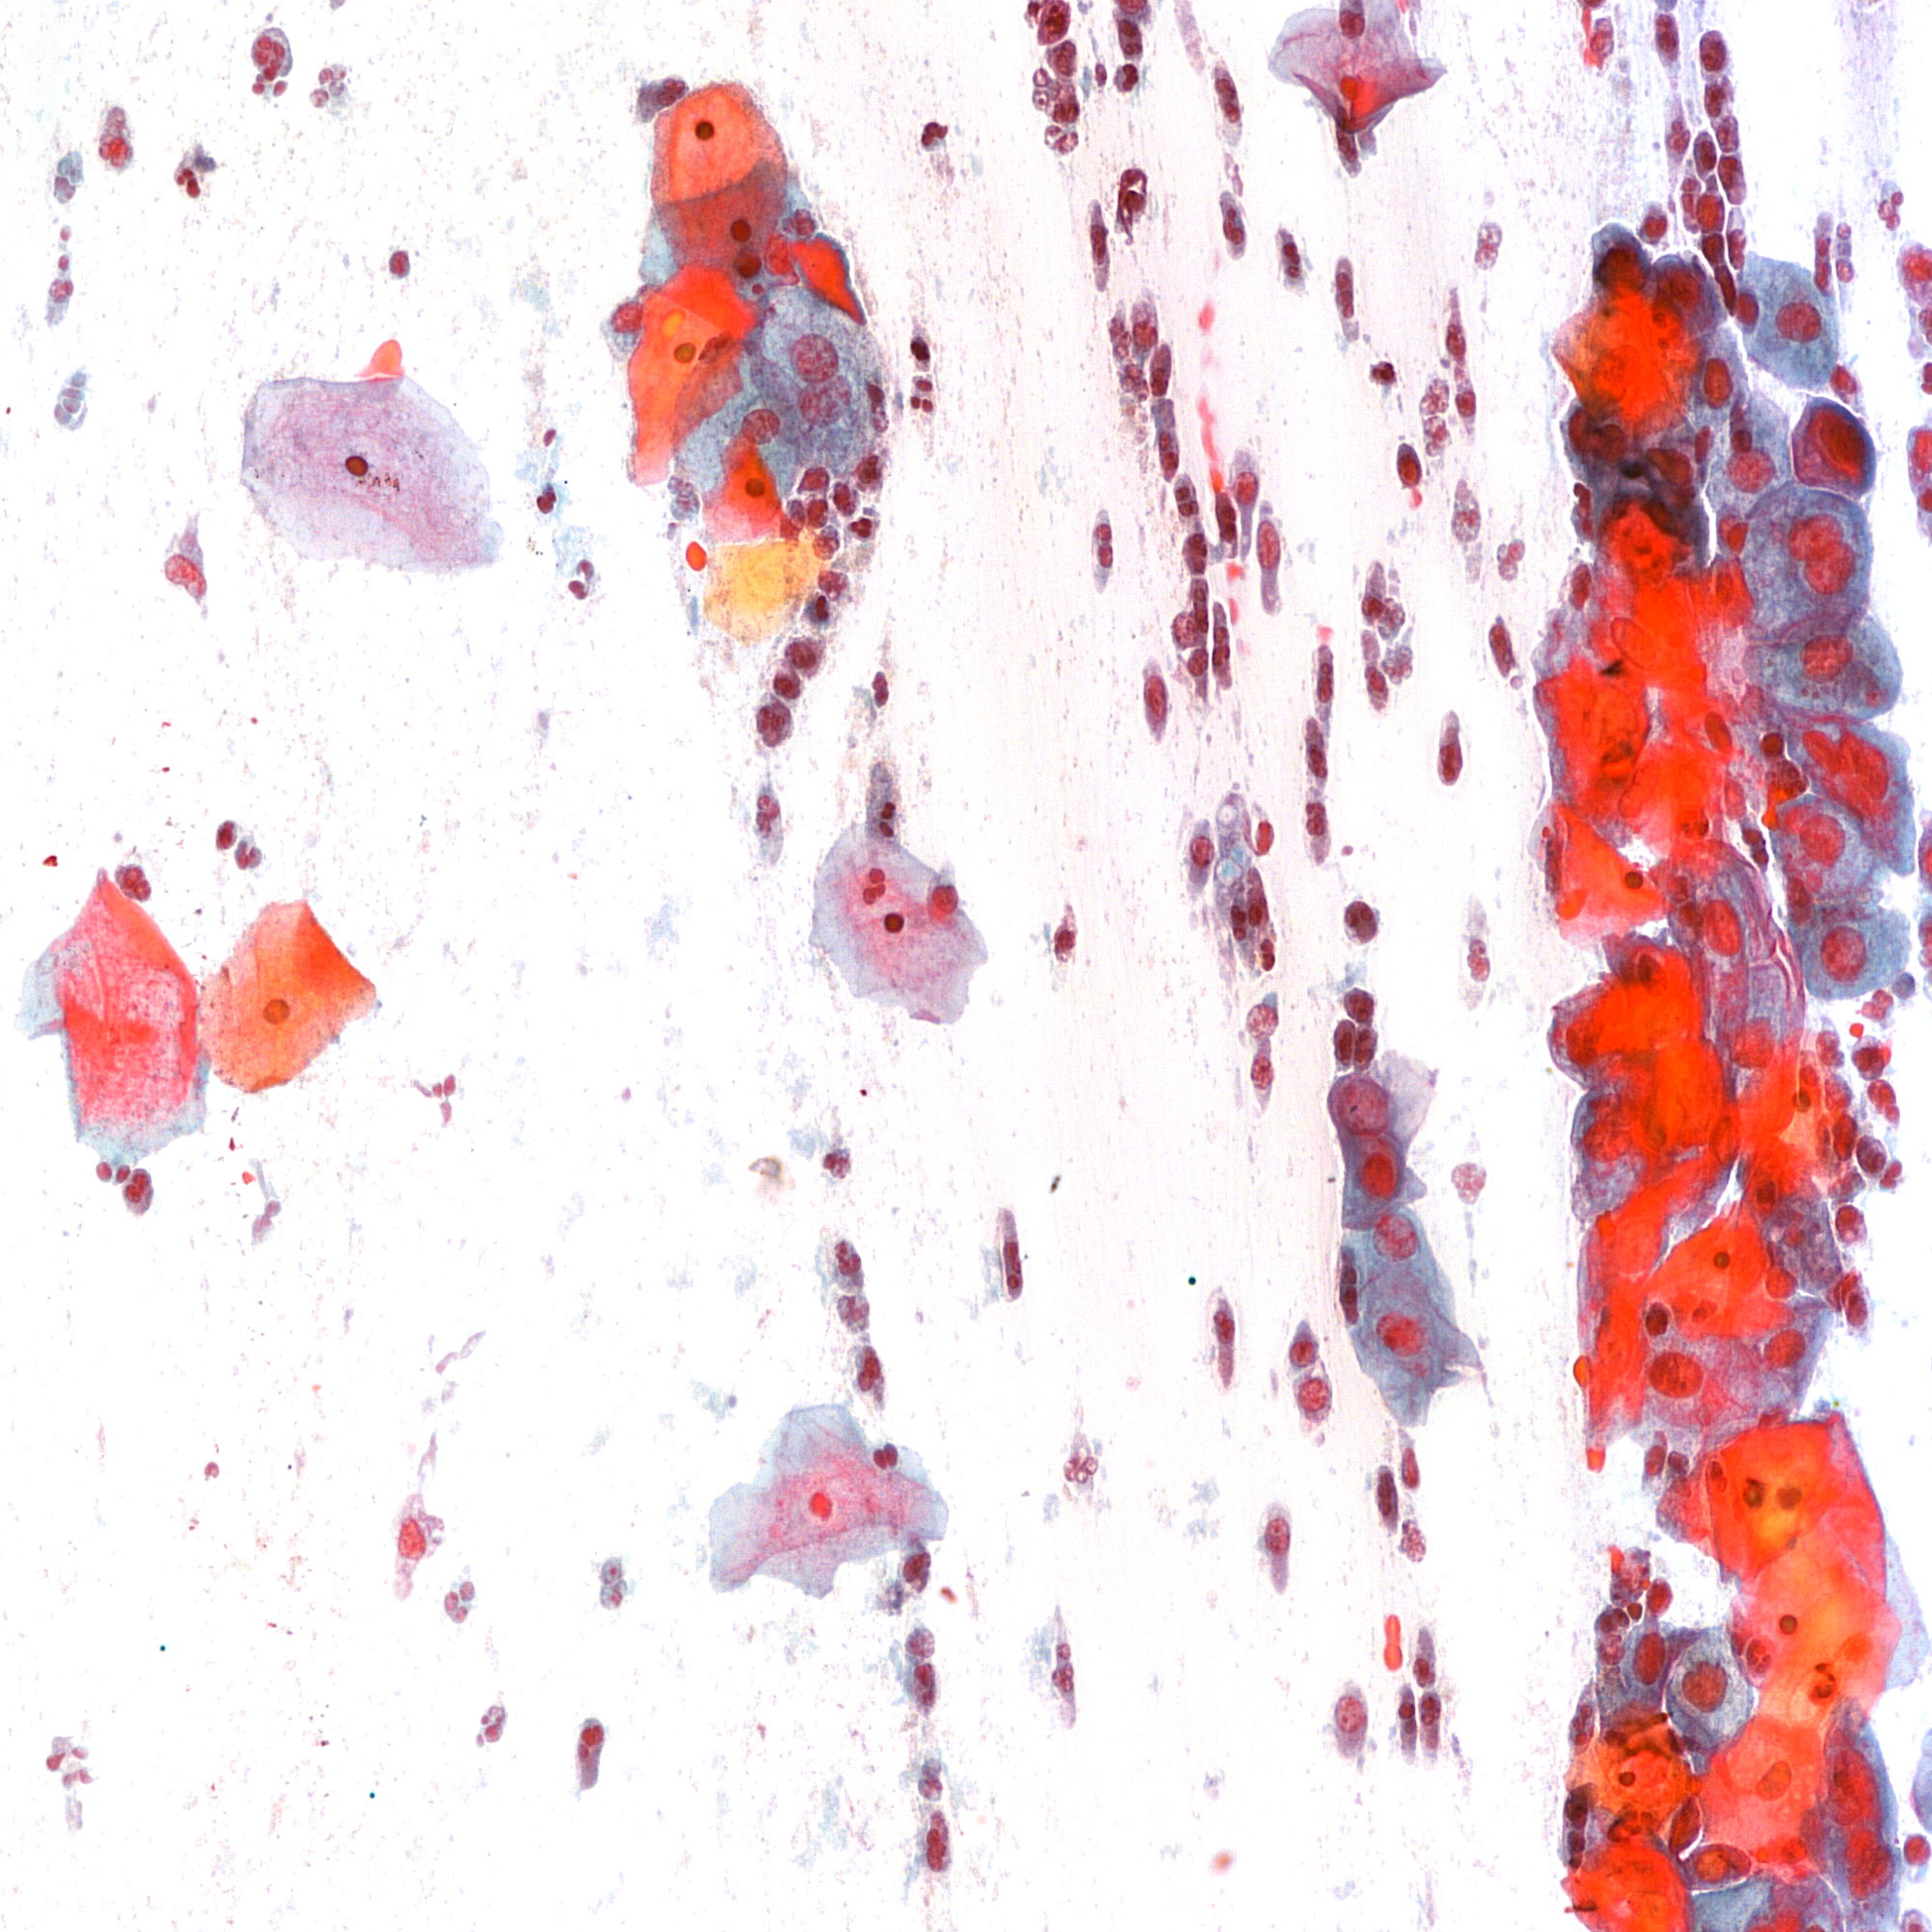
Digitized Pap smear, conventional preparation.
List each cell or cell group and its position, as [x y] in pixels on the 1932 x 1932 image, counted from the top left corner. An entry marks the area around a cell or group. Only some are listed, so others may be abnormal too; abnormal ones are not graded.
Abnormal cells (epithelial cell abnormality): [856 360]
Negative for intraepithelial lesion or malignancy (NILM): [1354 69]; [335 442]; [896 928]; [829 1499]